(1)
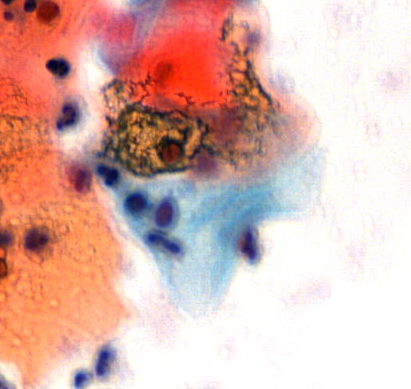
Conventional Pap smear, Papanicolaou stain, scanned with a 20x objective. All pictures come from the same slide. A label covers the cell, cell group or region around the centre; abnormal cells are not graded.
{"screening_result": "not interpretable"}
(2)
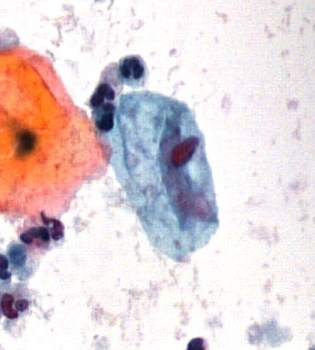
{"screening_result": "normal cells (NILM)"}
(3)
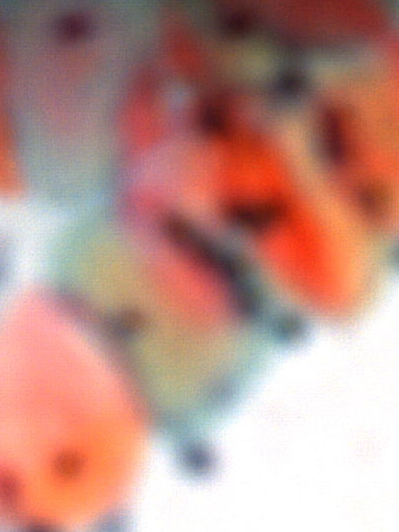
{"screening_result": "not interpretable"}
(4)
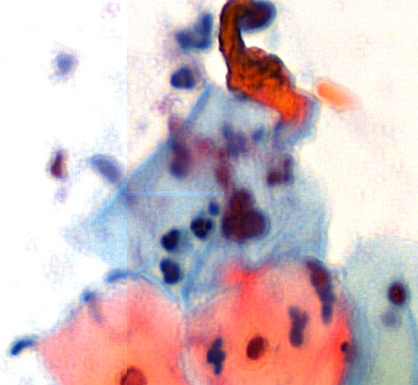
{"screening_result": "not interpretable"}